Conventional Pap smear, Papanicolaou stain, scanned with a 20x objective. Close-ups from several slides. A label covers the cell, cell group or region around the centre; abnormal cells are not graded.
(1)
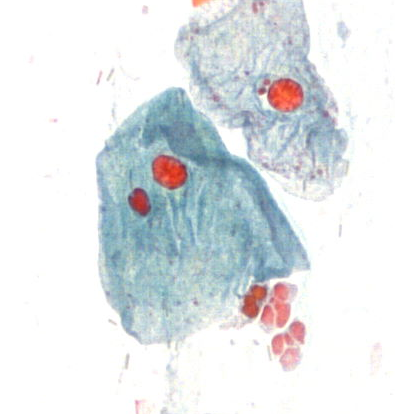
Classified as normal, NILM.
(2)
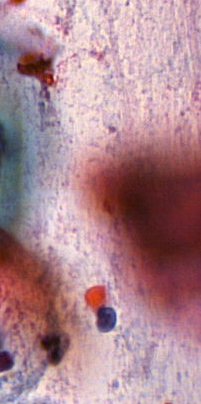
Classified as not suitable for evaluation.
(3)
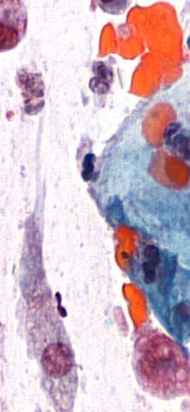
Classified as not suitable for evaluation.
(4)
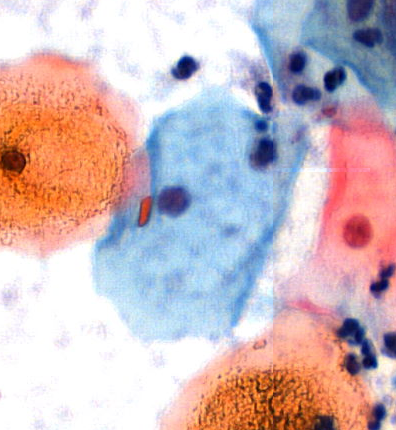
Interpretation: not suitable for evaluation.
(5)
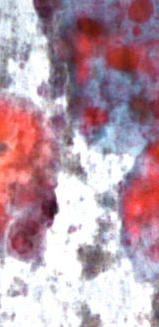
Interpretation: not suitable for evaluation.
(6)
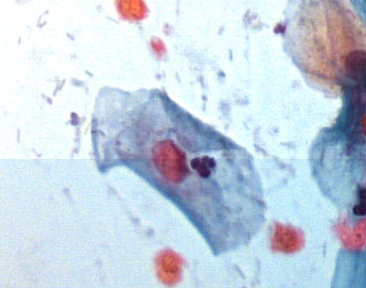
Seen here: normal, NILM.
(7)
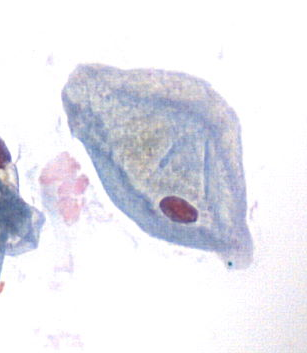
Normal, NILM.
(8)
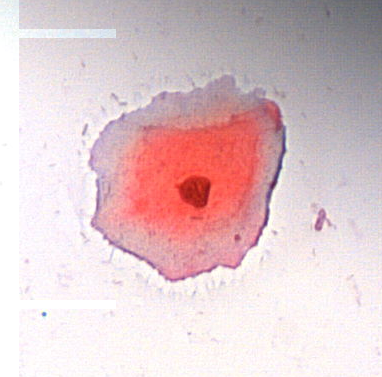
Read as normal, NILM.